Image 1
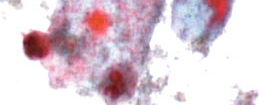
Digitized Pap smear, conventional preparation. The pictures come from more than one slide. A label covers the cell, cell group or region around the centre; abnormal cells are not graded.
Screening result: unsuitable for assessment
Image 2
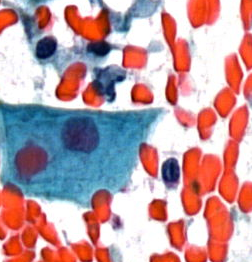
Screening result: normal cells (NILM)
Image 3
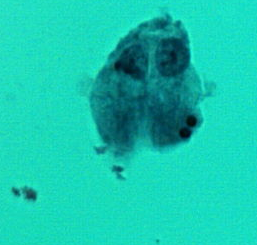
Screening result: normal cells (NILM)
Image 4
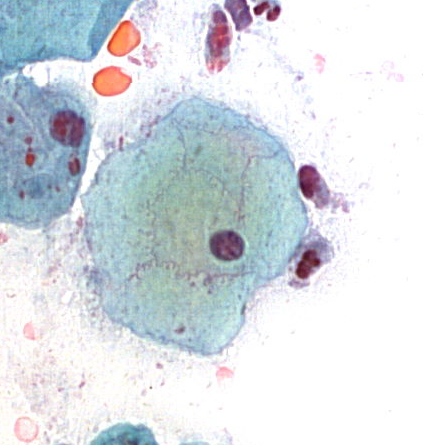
Screening result: normal cells (NILM)
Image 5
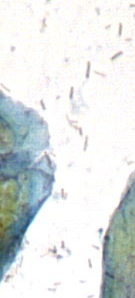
Screening result: unsuitable for assessment